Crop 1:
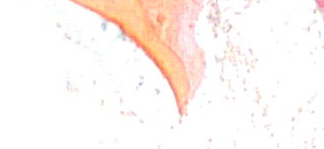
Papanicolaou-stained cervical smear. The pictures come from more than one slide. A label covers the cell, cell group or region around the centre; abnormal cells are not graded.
Read as unsuitable for assessment.
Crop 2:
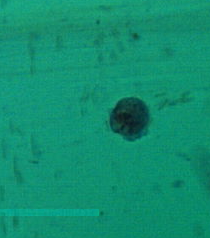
Seen here: unsuitable for assessment.
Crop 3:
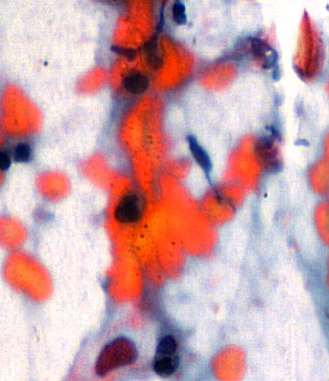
Interpretation: abnormal epithelial cells.
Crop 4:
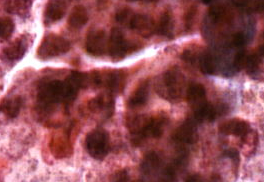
Unsuitable for assessment.